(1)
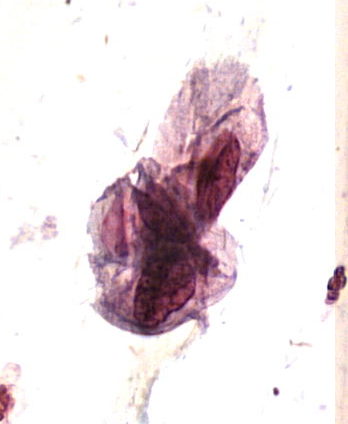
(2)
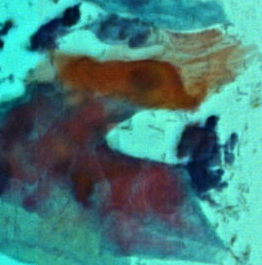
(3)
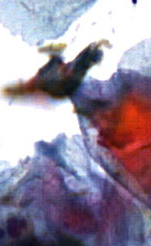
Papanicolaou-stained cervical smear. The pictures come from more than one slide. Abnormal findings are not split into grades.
Image 1: epithelial cell abnormality
Image 2: unsuitable for assessment
Image 3: unsuitable for assessment